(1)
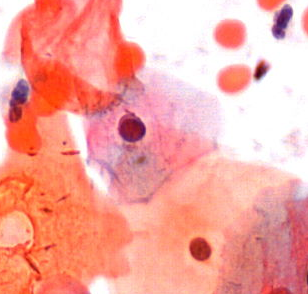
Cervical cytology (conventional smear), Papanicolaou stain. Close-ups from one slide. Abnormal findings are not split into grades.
Screening result: no epithelial abnormality (NILM)
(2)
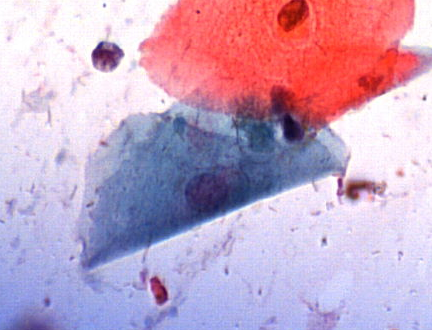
Screening result: no epithelial abnormality (NILM)
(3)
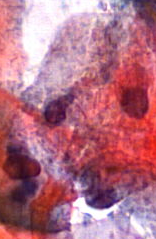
Screening result: not suitable for evaluation
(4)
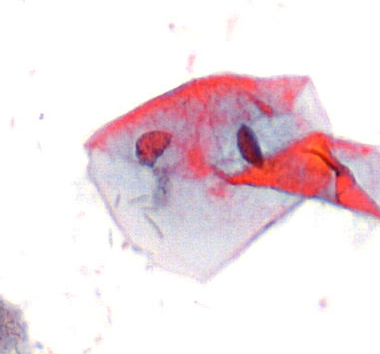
Screening result: no epithelial abnormality (NILM)
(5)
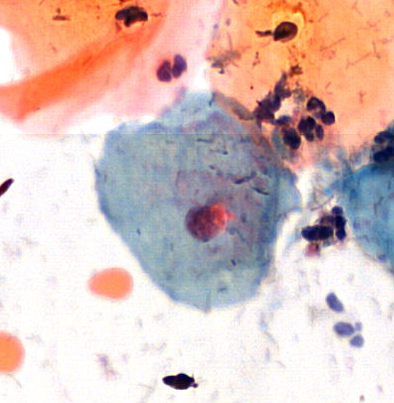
Screening result: no epithelial abnormality (NILM)
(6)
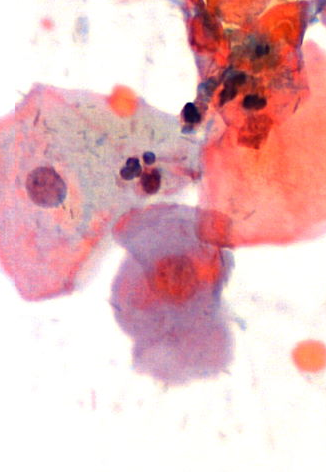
Screening result: no epithelial abnormality (NILM)